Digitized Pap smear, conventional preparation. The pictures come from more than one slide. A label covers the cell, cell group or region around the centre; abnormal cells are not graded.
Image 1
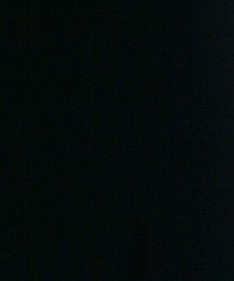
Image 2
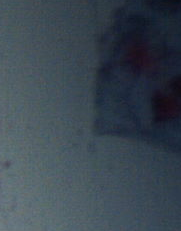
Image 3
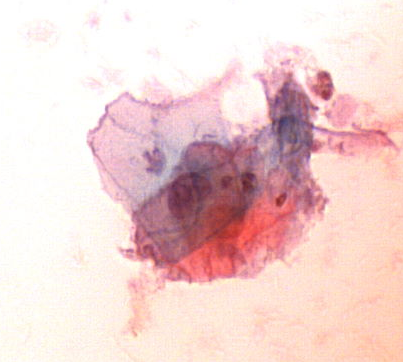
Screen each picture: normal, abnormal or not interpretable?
Image 1: unsuitable for assessment
Image 2: unsuitable for assessment
Image 3: normal cells (NILM)